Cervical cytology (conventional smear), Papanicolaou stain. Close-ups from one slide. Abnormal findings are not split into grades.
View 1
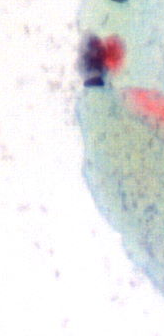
Read as not suitable for evaluation.
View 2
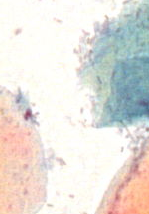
Classified as not suitable for evaluation.
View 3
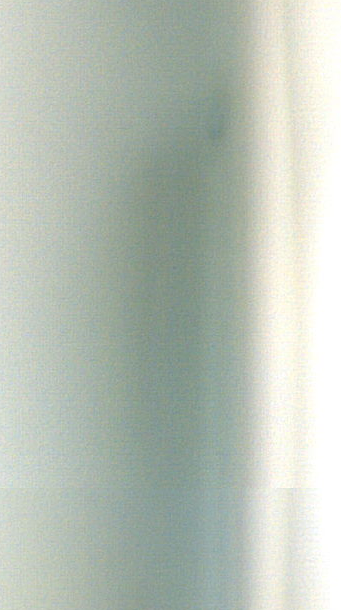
Seen here: not suitable for evaluation.
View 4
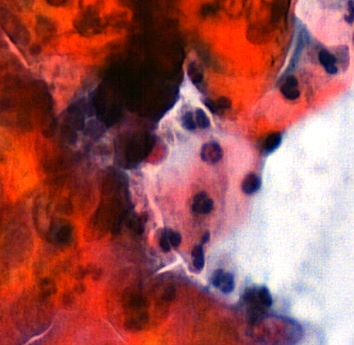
Not suitable for evaluation.
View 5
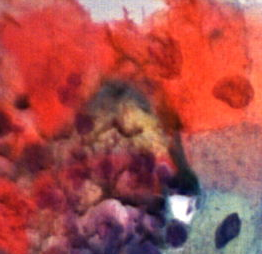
Seen here: no epithelial abnormality (NILM).
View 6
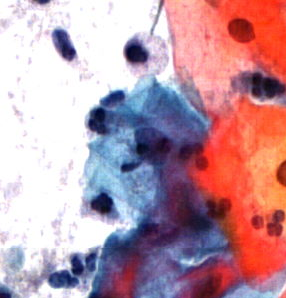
No epithelial abnormality (NILM).